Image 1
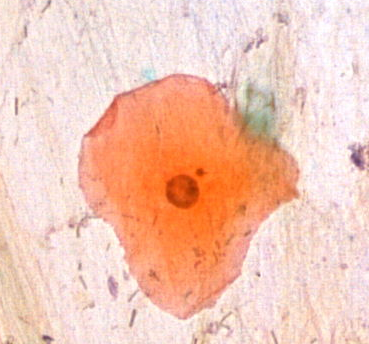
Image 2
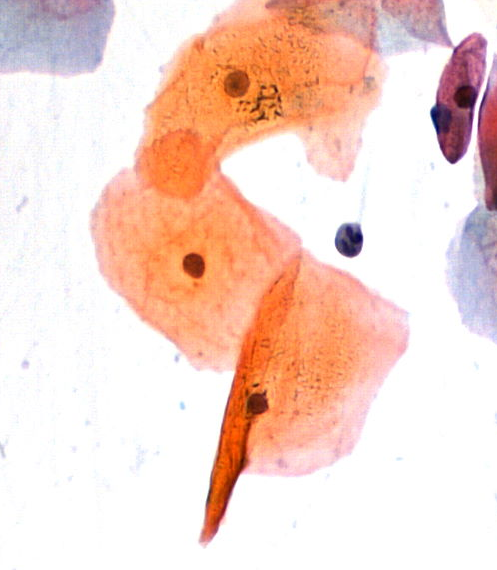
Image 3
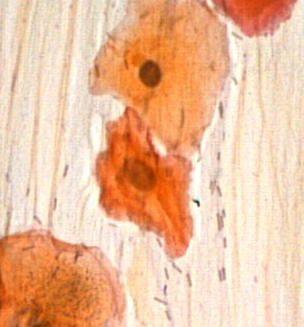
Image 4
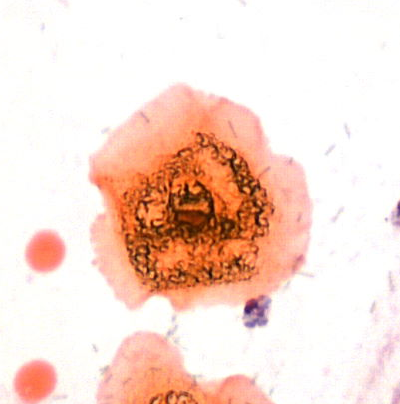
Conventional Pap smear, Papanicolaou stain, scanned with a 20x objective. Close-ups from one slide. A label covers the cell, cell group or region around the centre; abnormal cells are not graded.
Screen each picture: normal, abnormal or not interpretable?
Image 1: normal, NILM
Image 2: normal, NILM
Image 3: normal, NILM
Image 4: normal, NILM